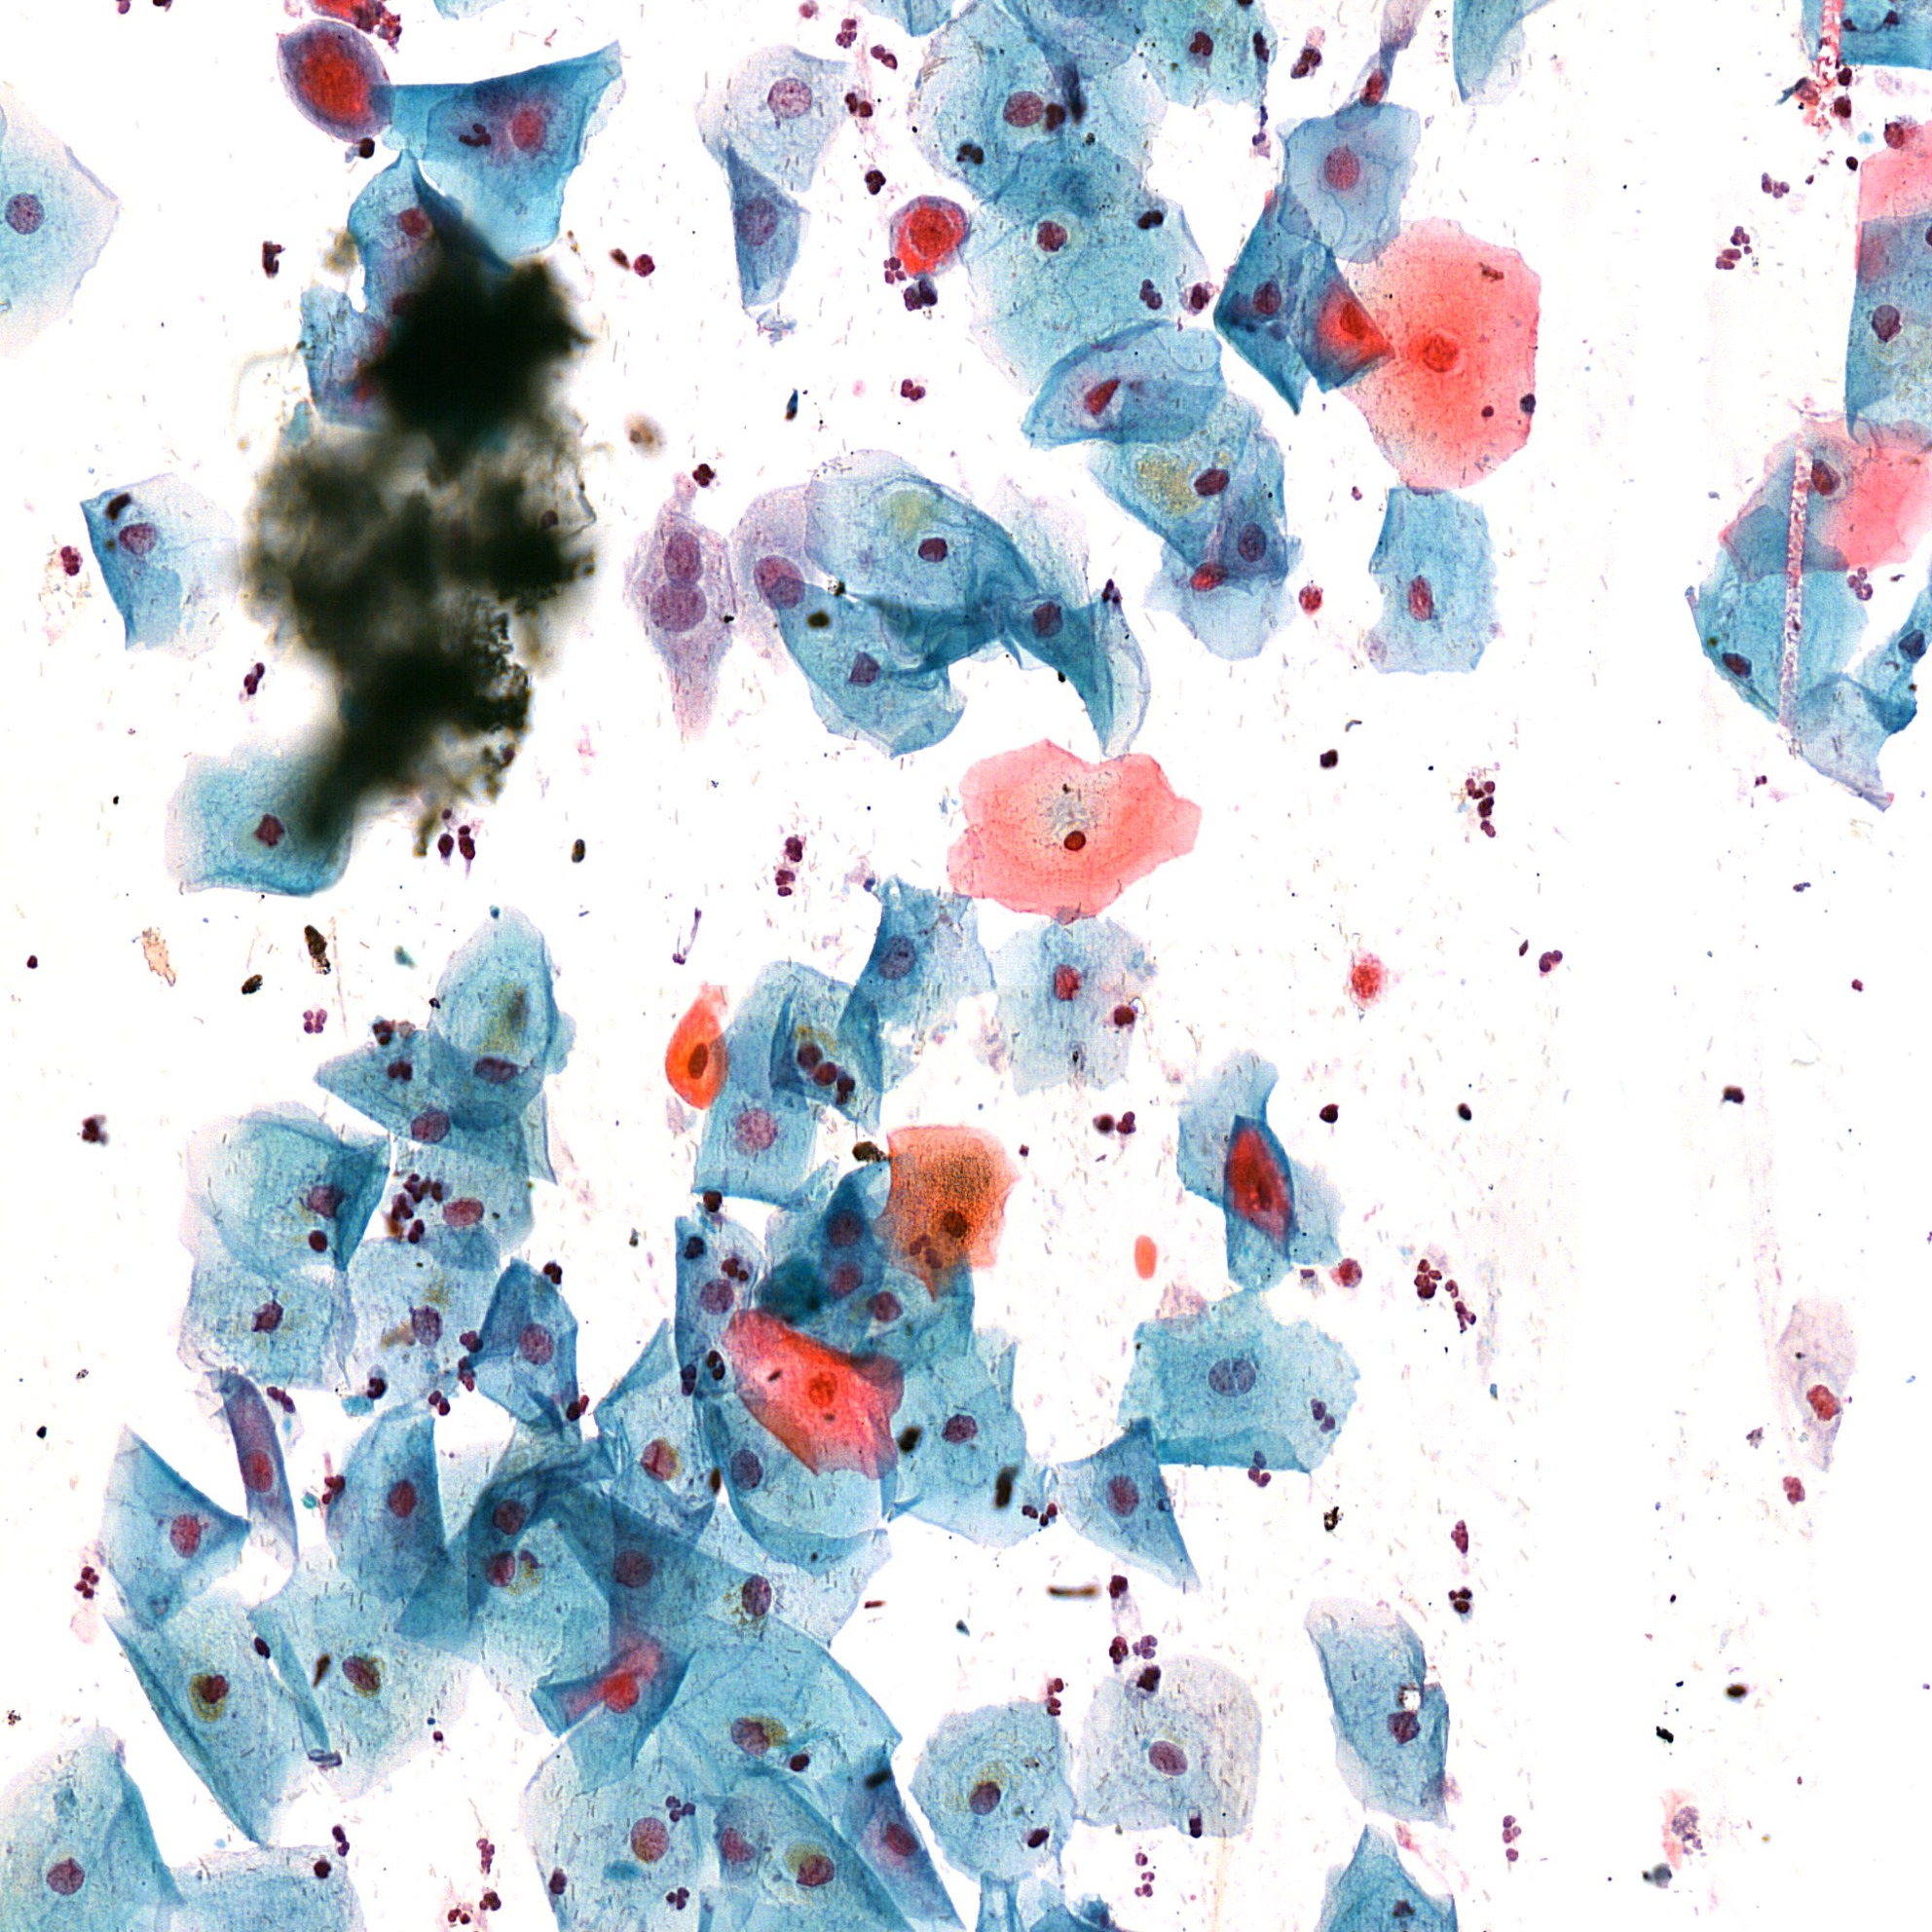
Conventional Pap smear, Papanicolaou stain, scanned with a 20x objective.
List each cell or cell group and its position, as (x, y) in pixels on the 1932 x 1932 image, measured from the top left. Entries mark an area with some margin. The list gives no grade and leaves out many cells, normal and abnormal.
Negative for intraepithelial lesion or malignancy (NILM): (41, 242); (1893, 266); (116, 575); (1432, 581); (271, 828); (1074, 828); (752, 1117); (1867, 1347); (1390, 1726); (1010, 1777); (1165, 1836); (110, 1853)